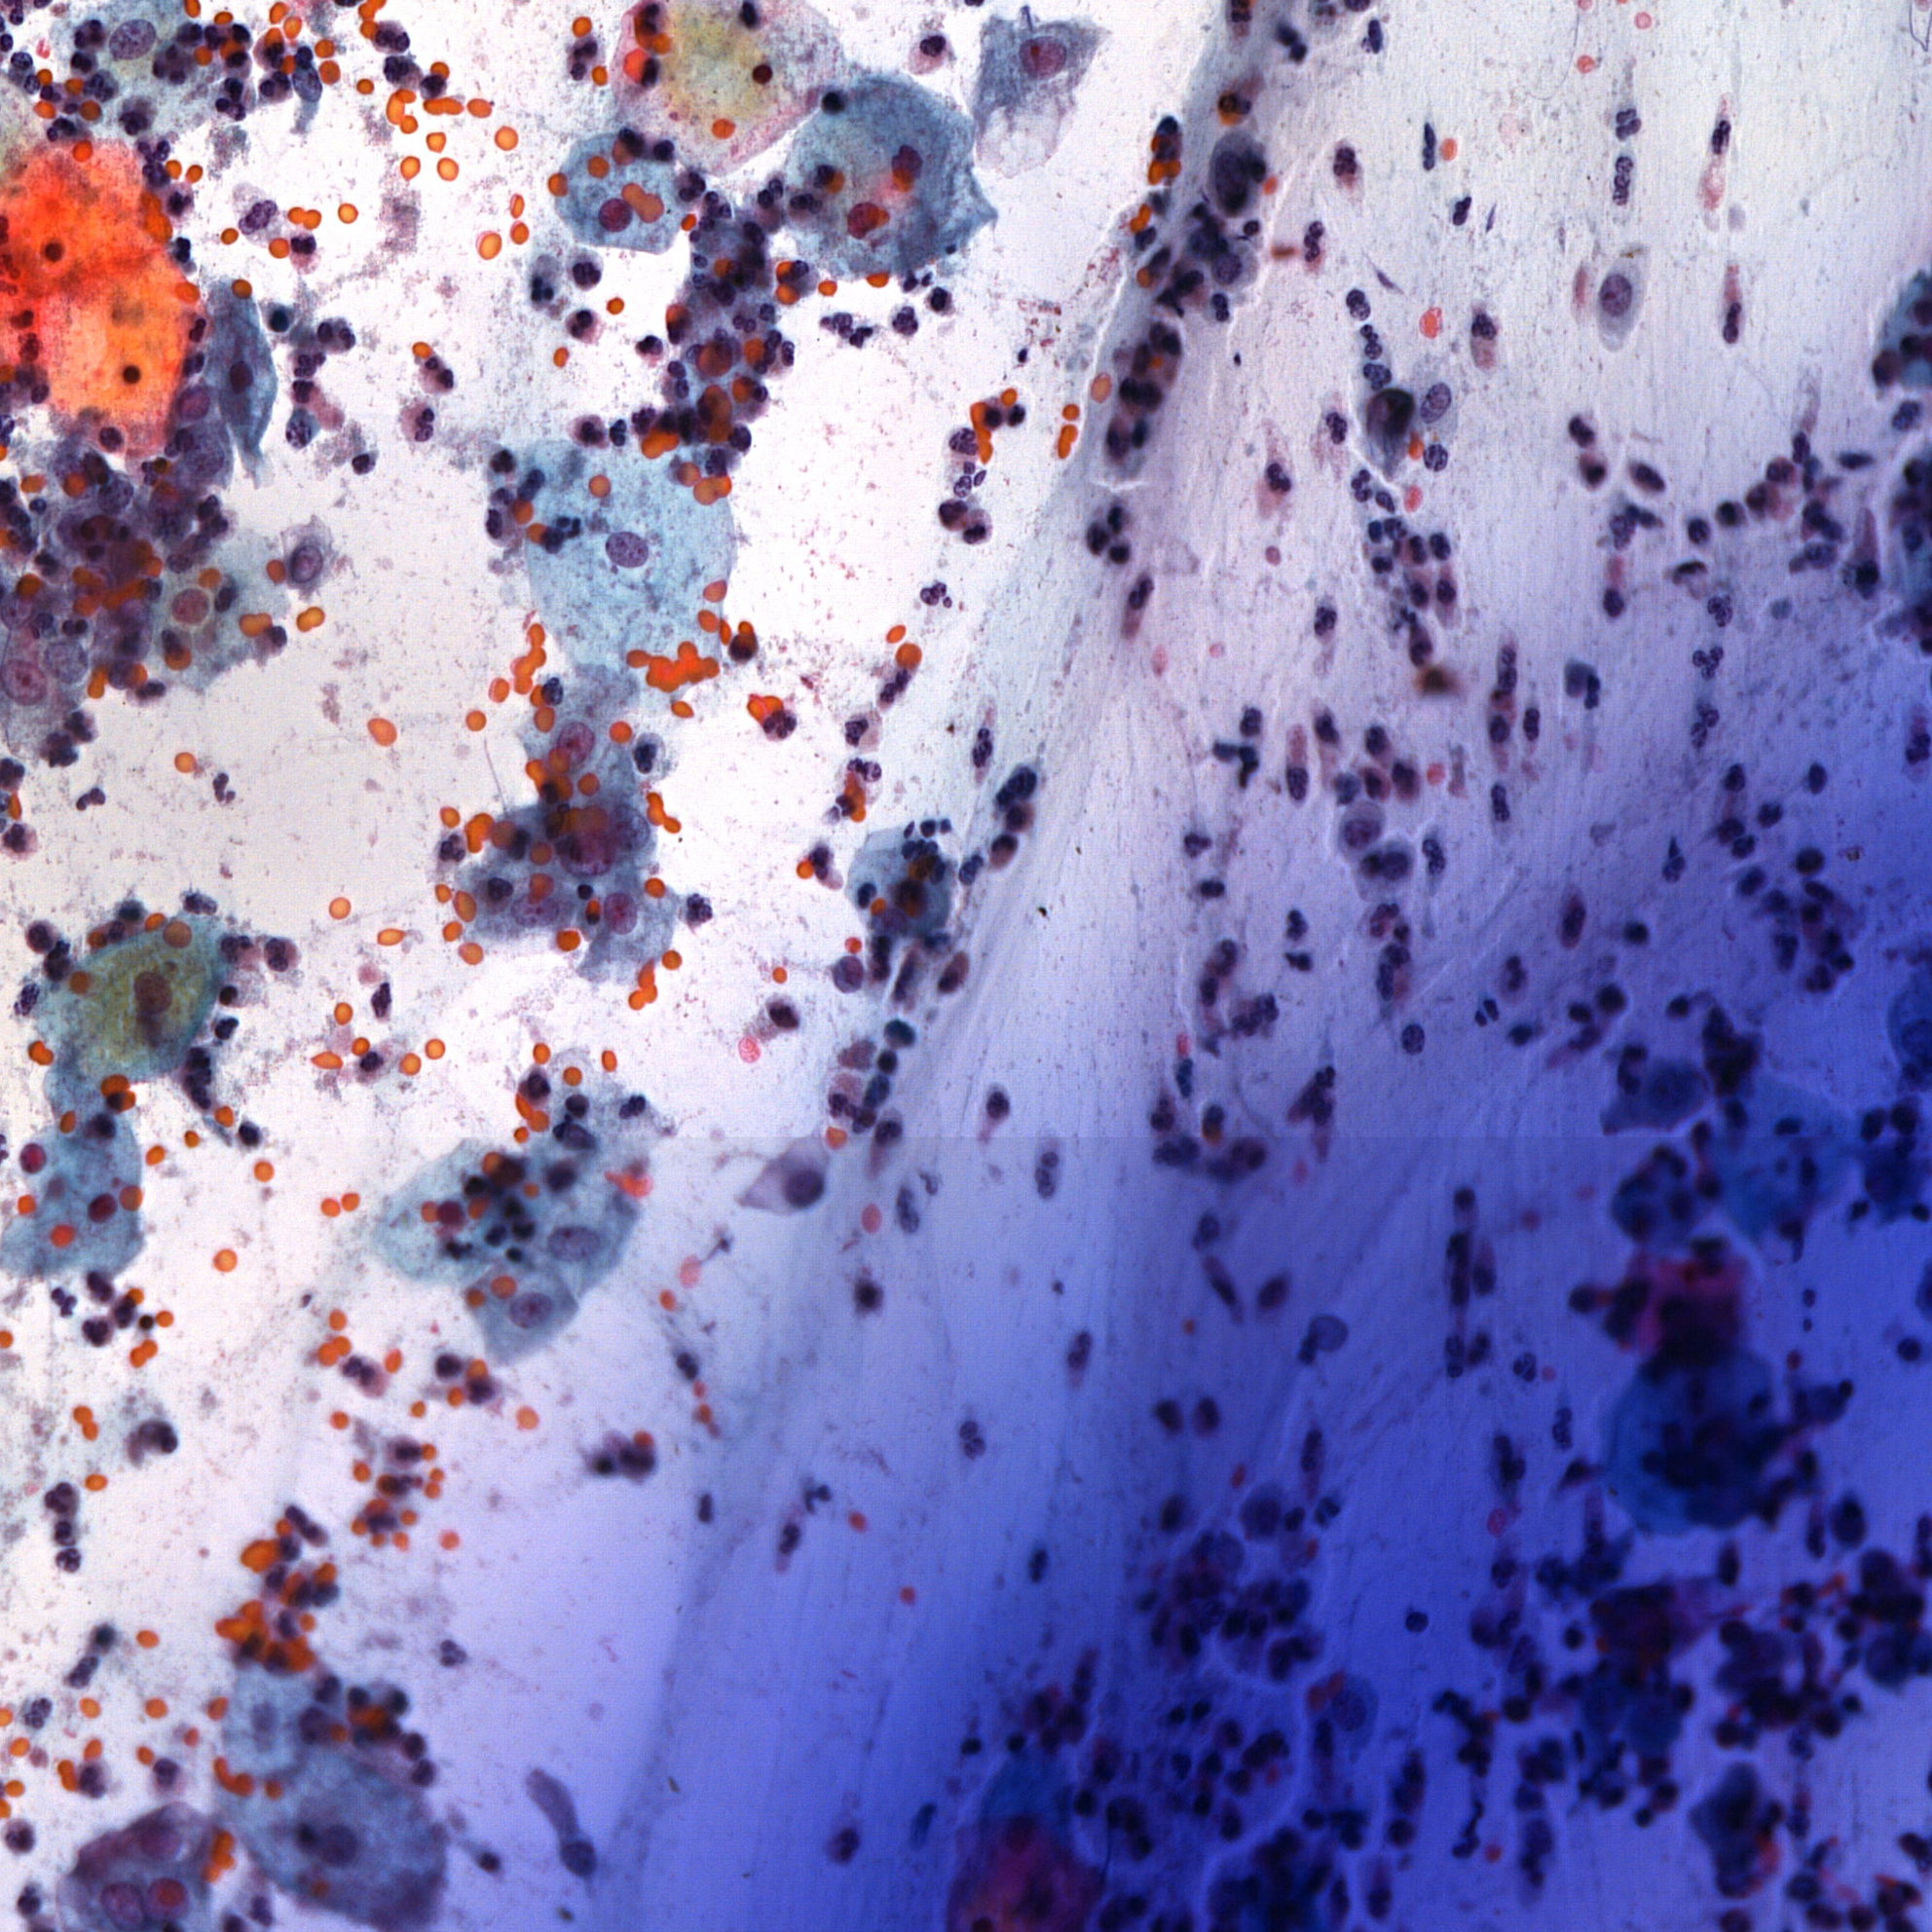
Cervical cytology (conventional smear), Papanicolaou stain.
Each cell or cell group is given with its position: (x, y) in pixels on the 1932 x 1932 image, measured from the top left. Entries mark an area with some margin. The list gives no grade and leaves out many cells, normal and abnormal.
Epithelial cell abnormality: (1032, 49); (571, 889)
Normal cells (NILM): (608, 214); (172, 304); (605, 534)